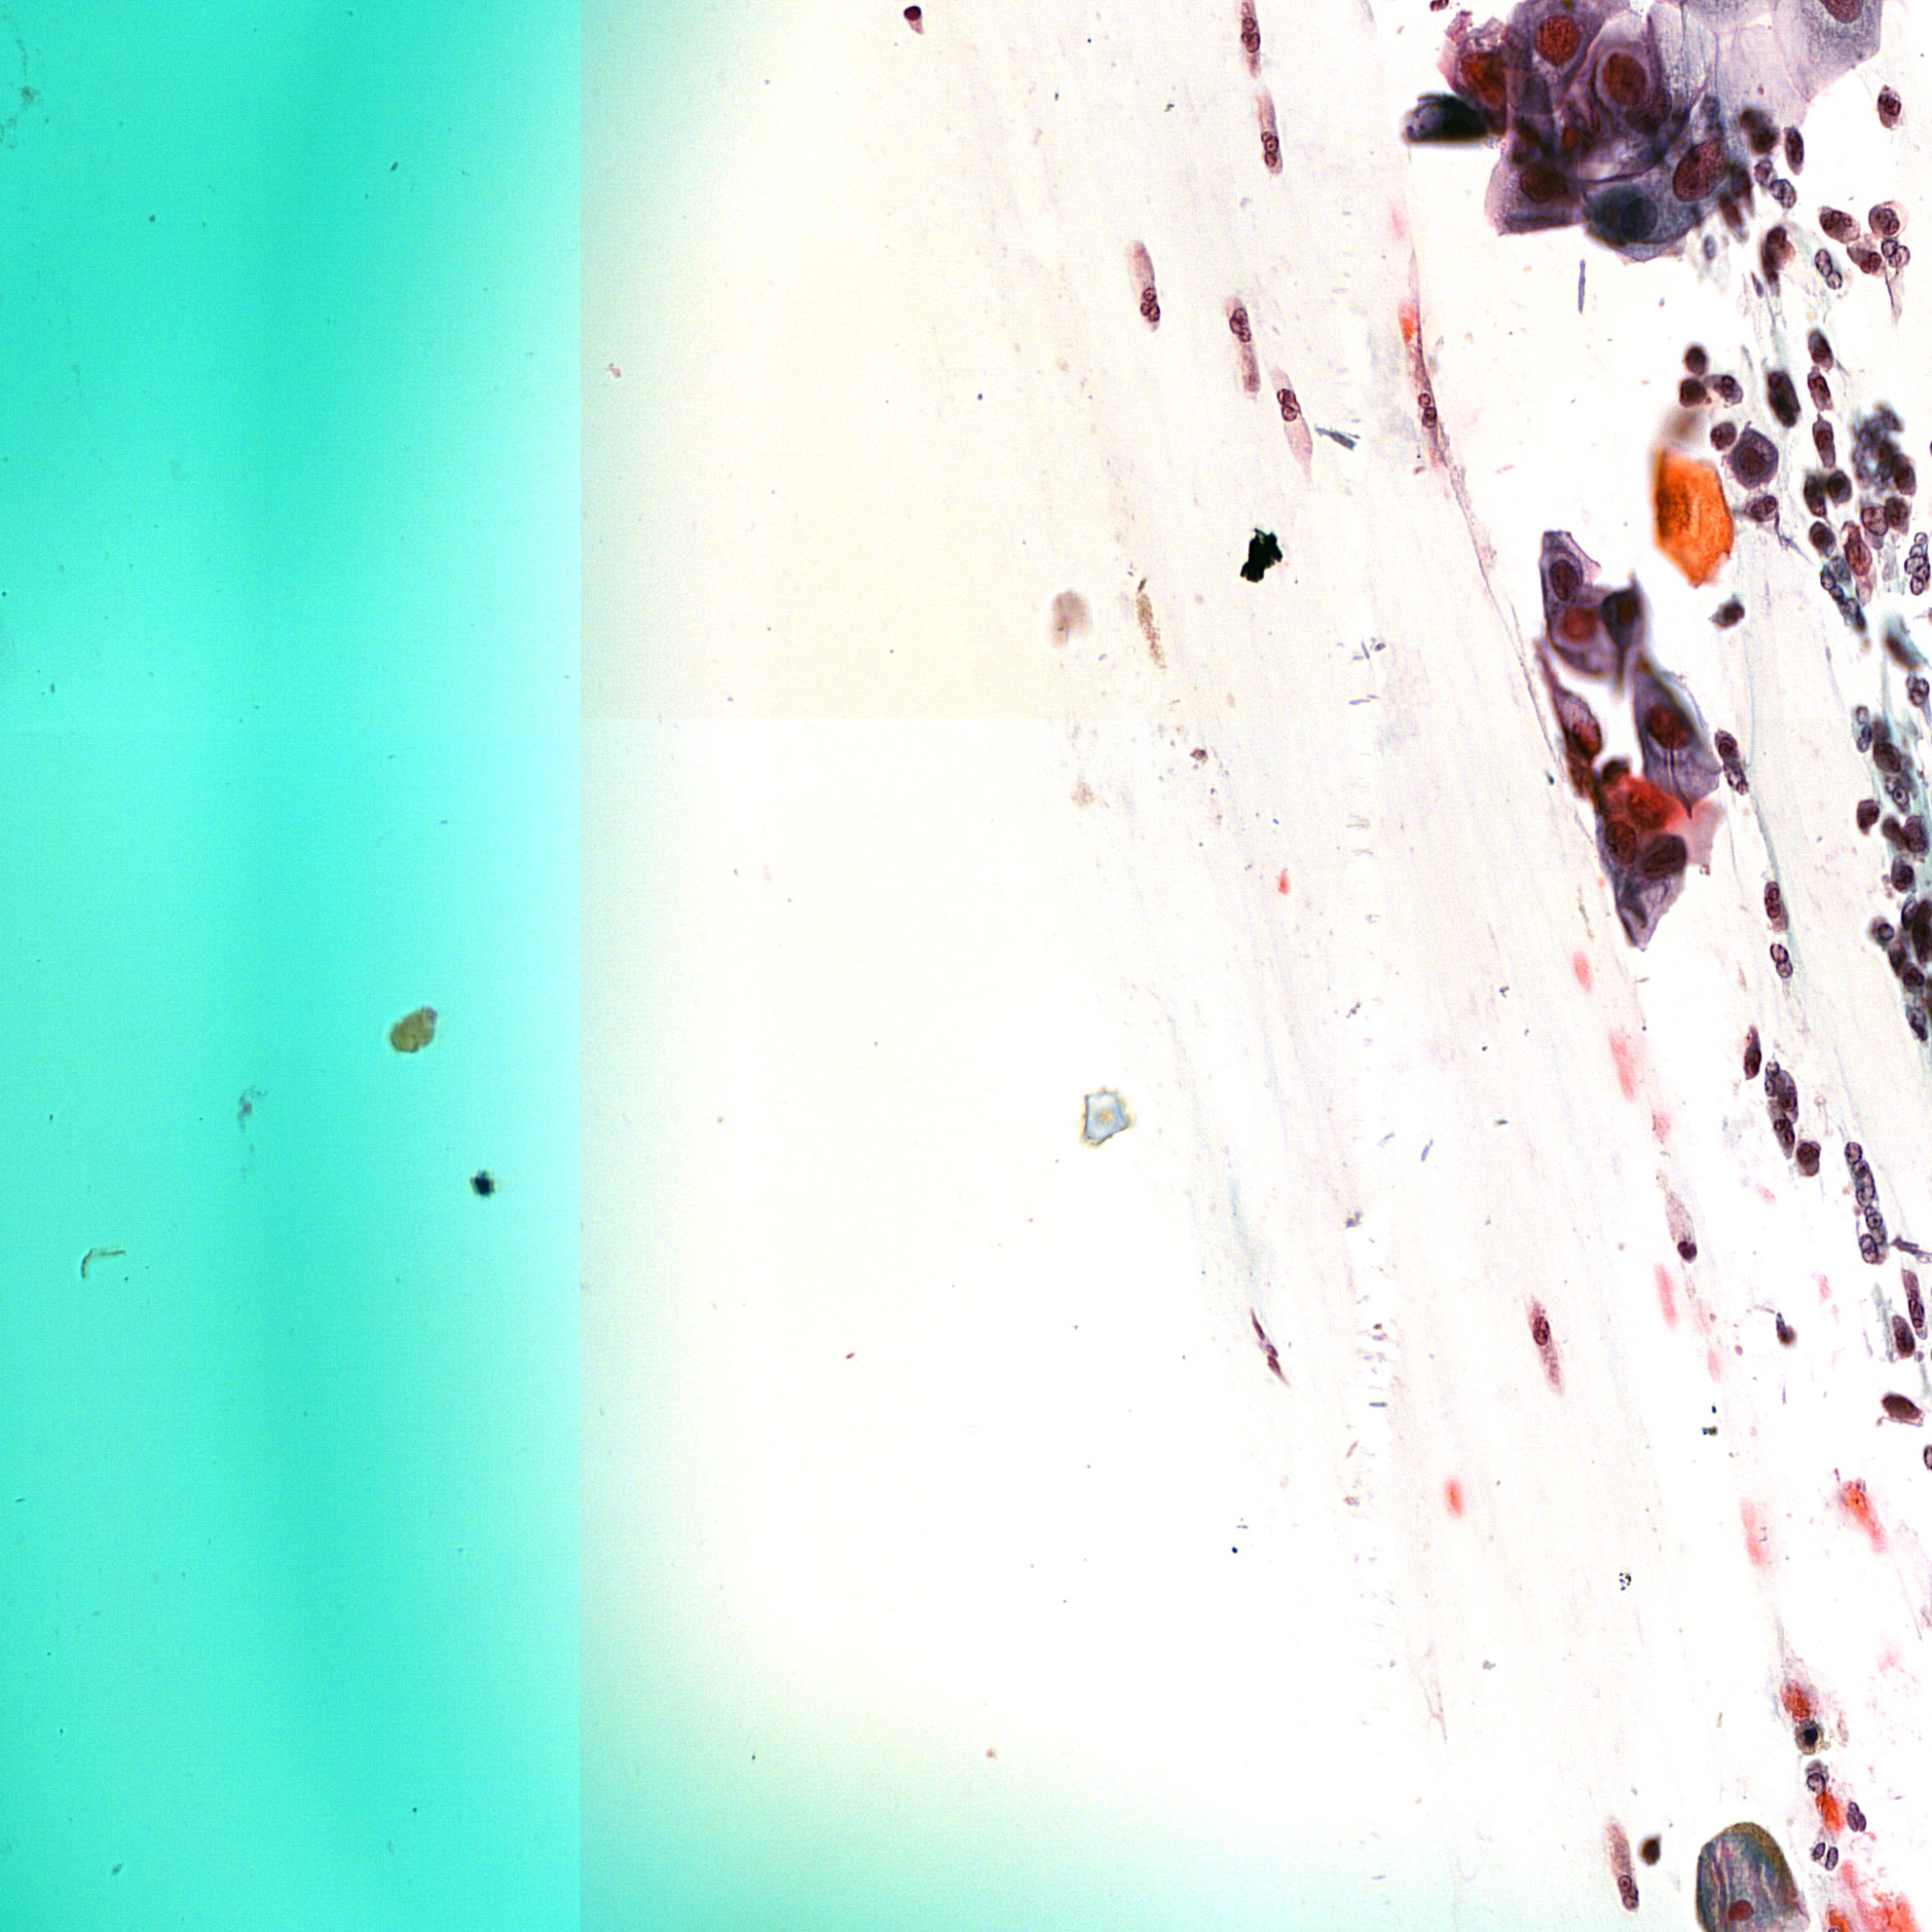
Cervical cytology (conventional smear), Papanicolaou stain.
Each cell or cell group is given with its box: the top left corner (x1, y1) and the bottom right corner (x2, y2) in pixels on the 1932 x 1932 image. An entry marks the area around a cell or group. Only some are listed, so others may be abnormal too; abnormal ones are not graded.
Abnormal epithelial cells: x1=1574, y1=0, x2=1932, y2=212; x1=1544, y1=361, x2=1847, y2=669; x1=1488, y1=623, x2=1817, y2=1007
Normal, NILM: x1=1606, y1=1735, x2=1878, y2=1932